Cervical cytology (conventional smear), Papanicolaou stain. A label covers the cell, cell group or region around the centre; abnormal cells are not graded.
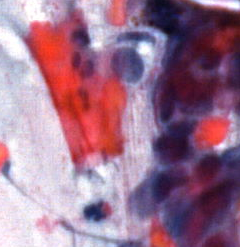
{"screening_result": "abnormal cells (epithelial cell abnormality)"}